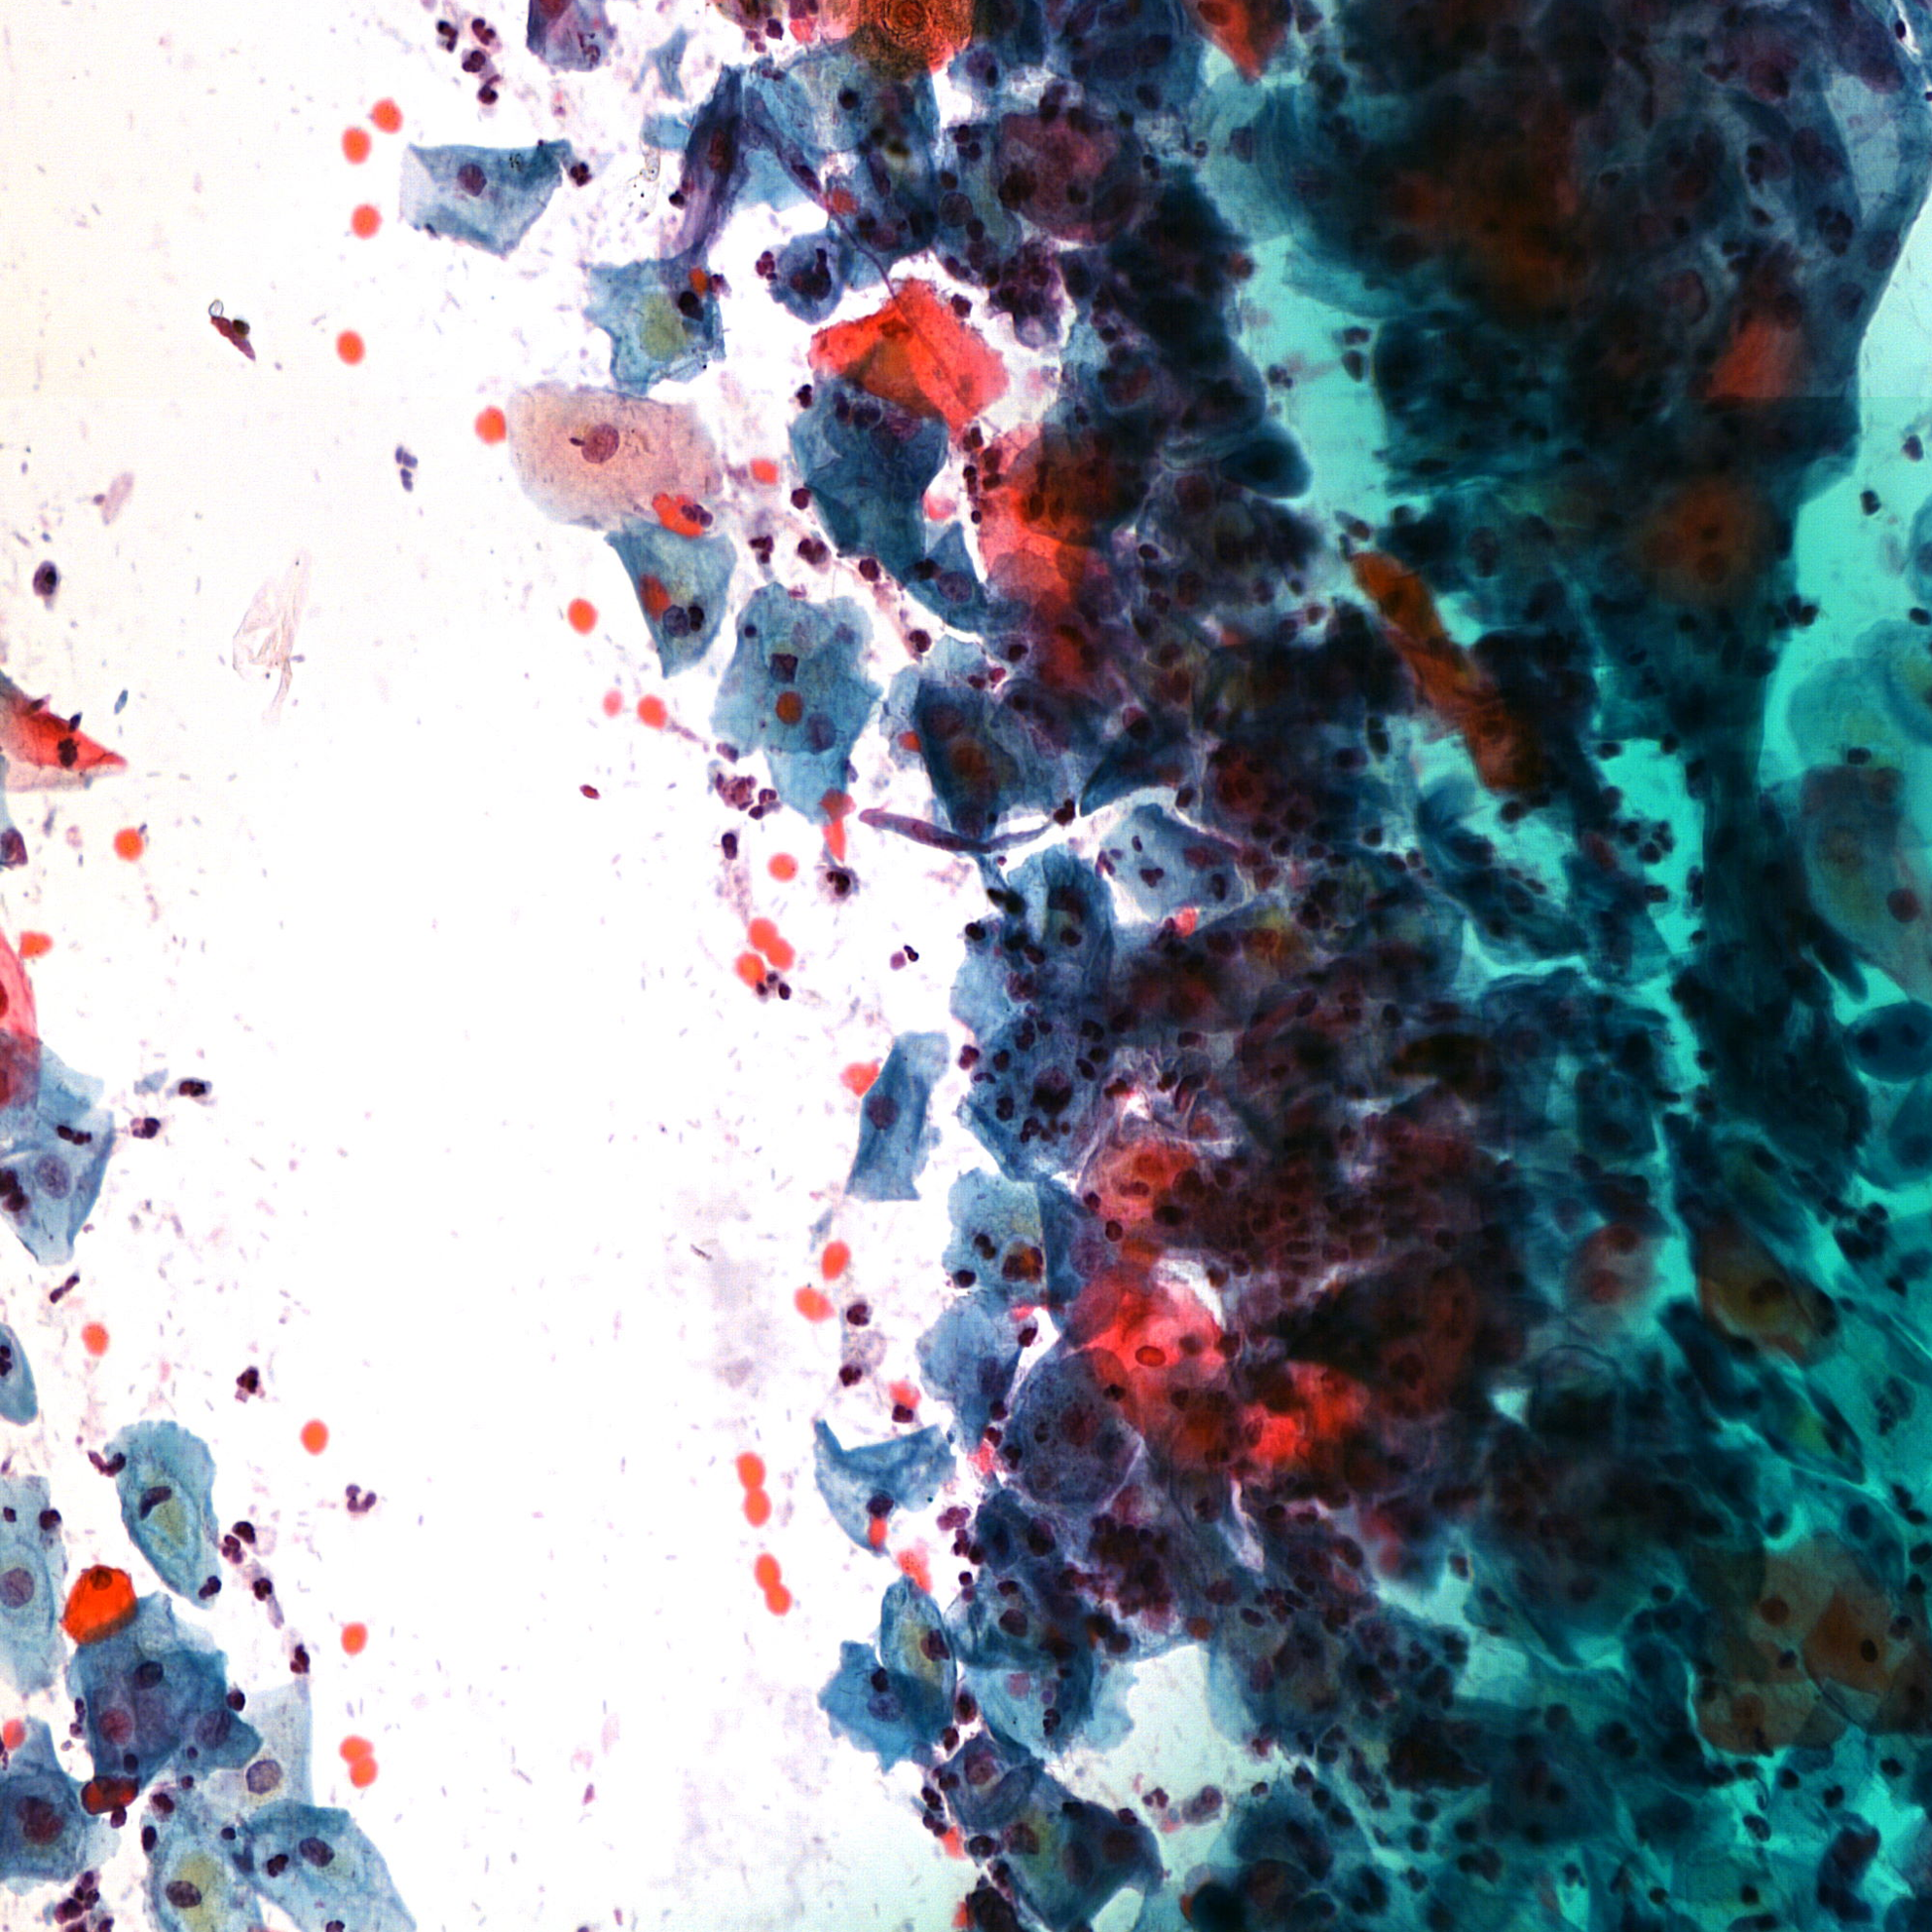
Papanicolaou-stained cervical smear.
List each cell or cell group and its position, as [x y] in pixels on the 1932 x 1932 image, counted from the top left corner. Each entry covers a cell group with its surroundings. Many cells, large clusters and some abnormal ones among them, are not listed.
- [487 197]: normal cells (NILM)
- [795 704]: normal cells (NILM)
- [896 1120]: normal cells (NILM)
- [52 1140]: normal cells (NILM)
- [879 1487]: normal cells (NILM)
- [169 1507]: normal cells (NILM)
- [45 1812]: epithelial cell abnormality